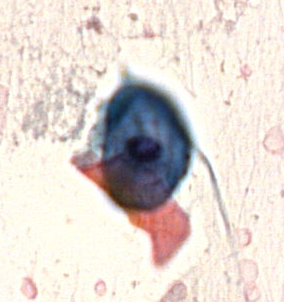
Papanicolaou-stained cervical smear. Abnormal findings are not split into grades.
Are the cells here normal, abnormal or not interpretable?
Read as unsuitable for assessment.